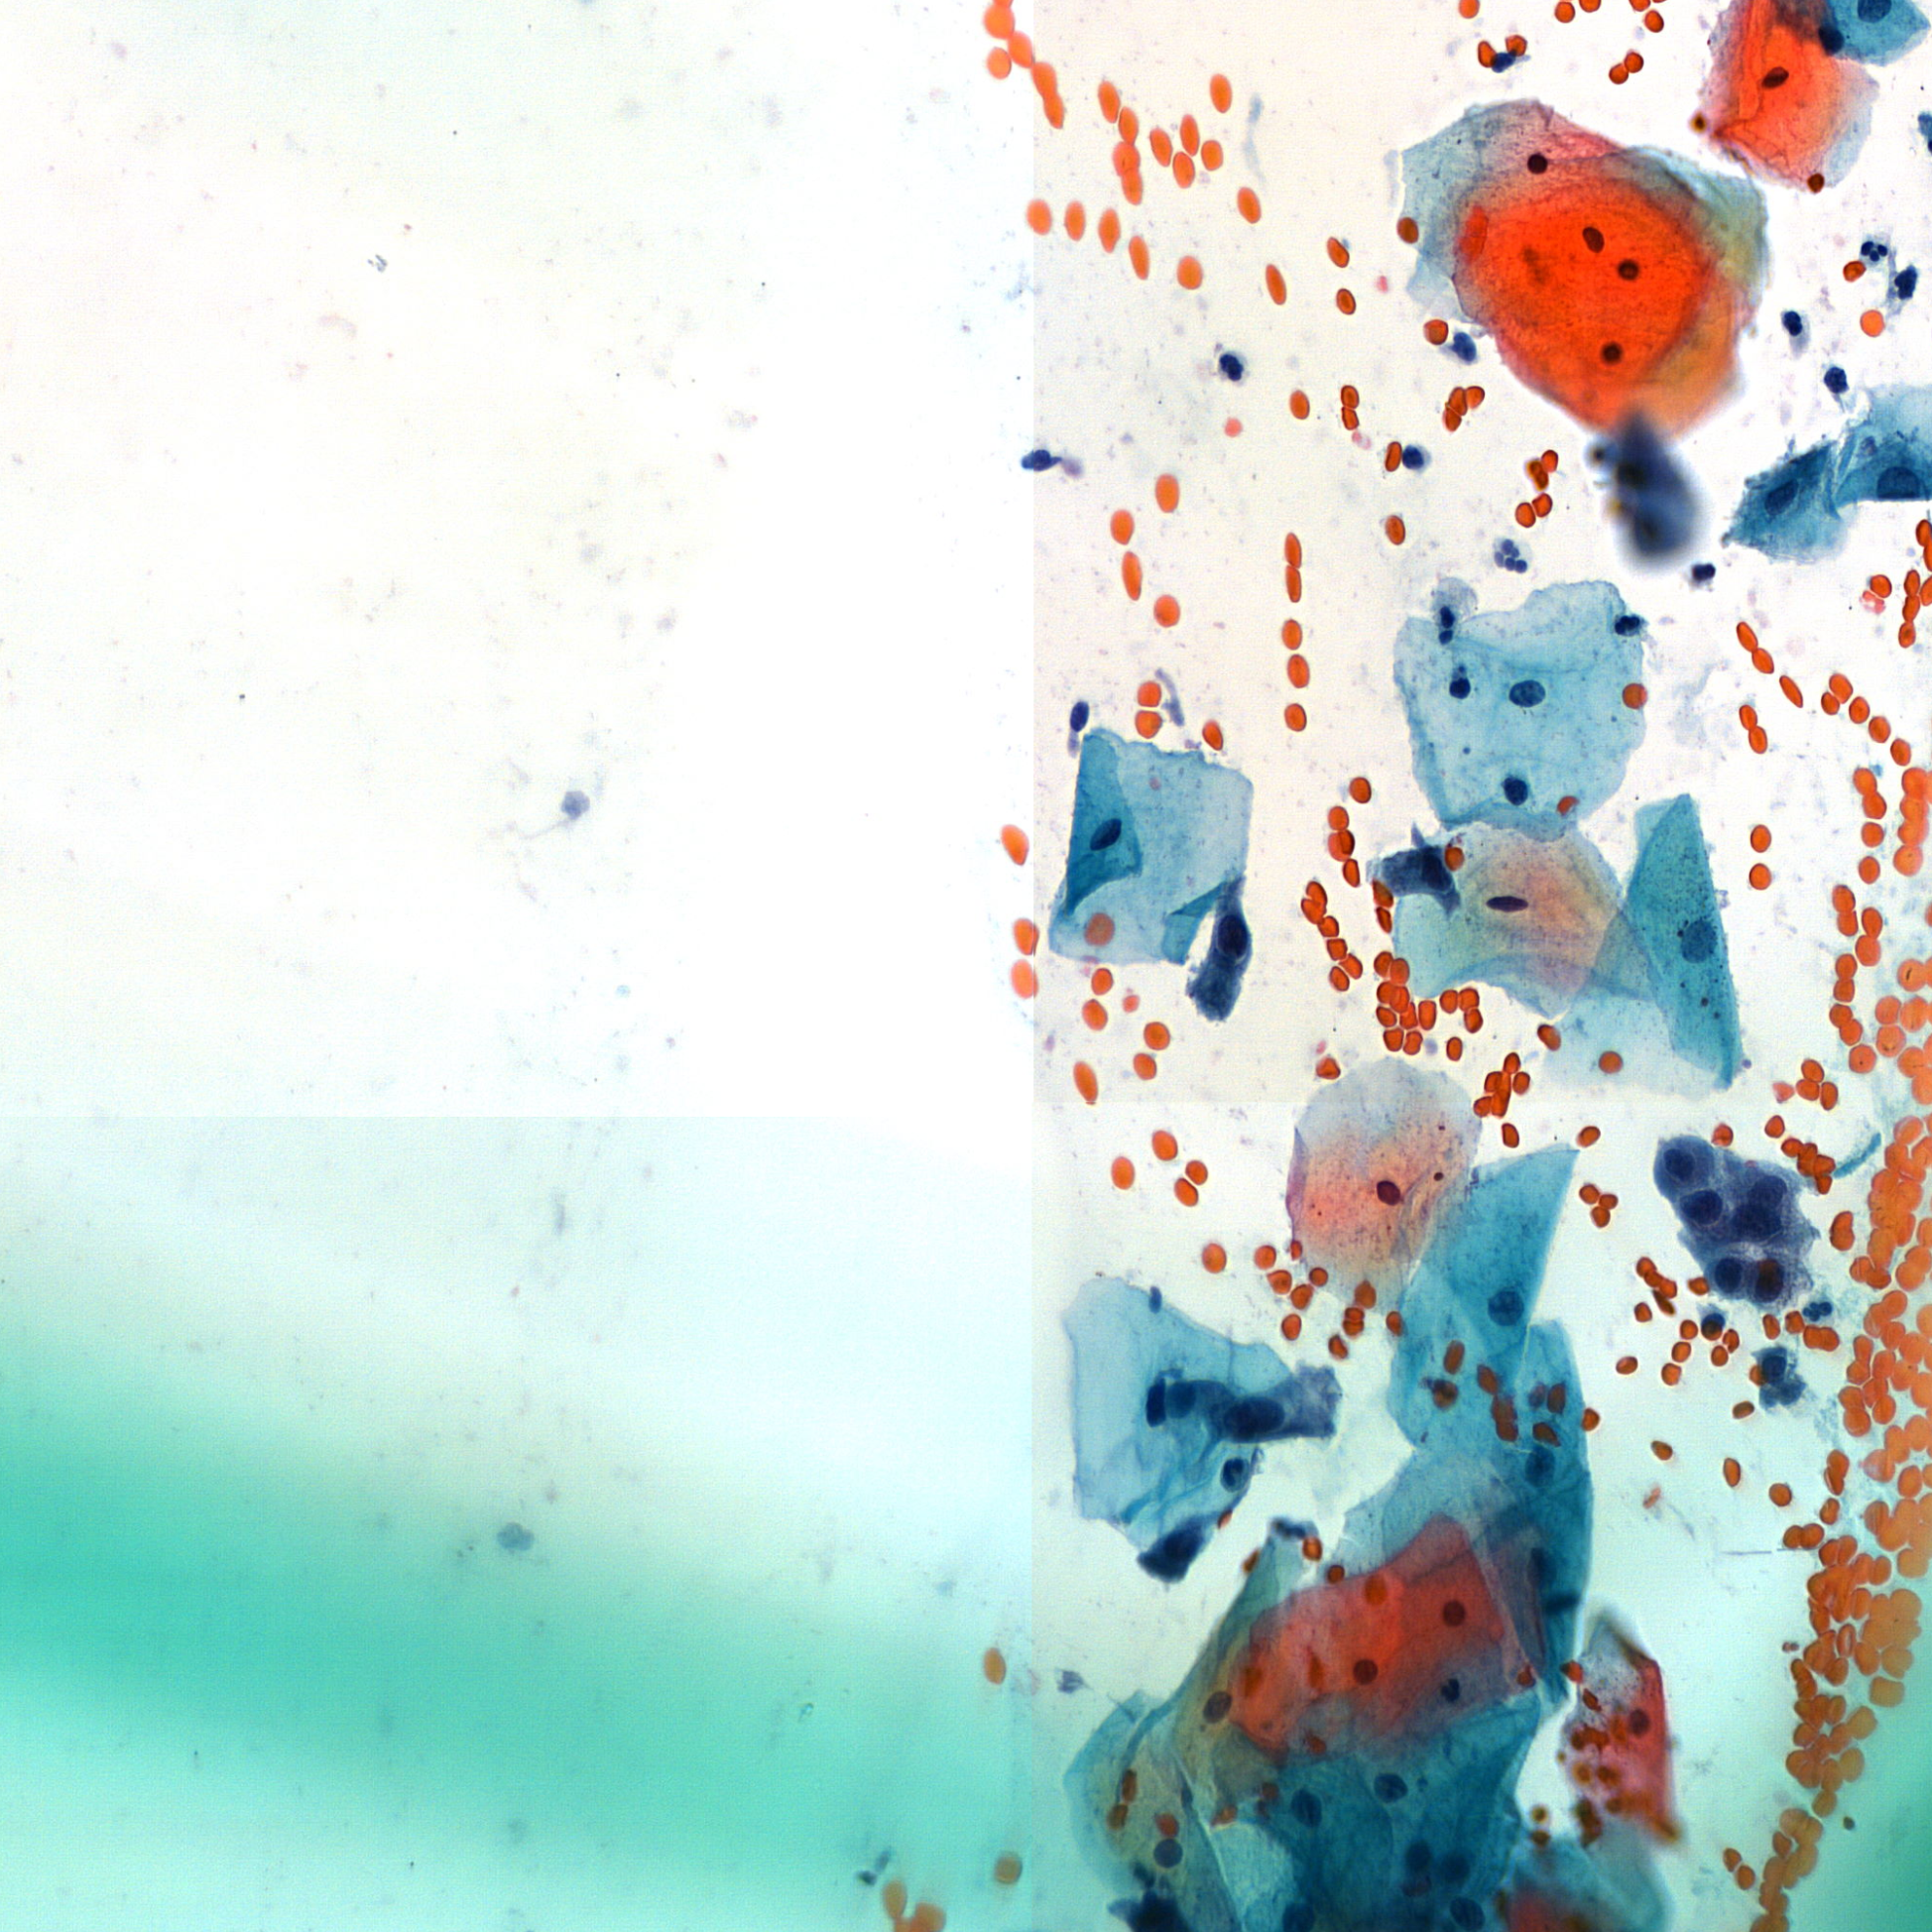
Cervical cytology (conventional smear), Papanicolaou stain.
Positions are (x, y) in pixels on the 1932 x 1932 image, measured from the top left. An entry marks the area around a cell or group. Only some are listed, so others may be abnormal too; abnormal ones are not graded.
Normal, NILM at (1769, 112)
Normal, NILM at (1588, 335)
Normal, NILM at (1525, 719)
Epithelial cell abnormality at (1739, 1216)